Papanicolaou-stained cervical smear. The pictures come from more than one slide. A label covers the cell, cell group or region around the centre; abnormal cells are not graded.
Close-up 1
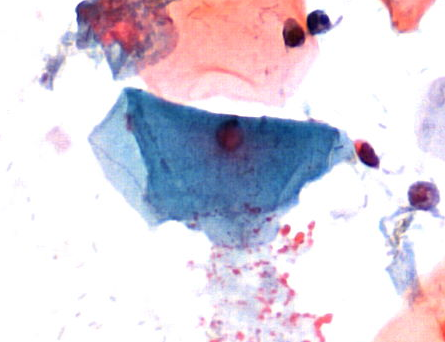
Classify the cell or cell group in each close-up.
Seen here: no epithelial abnormality (NILM).
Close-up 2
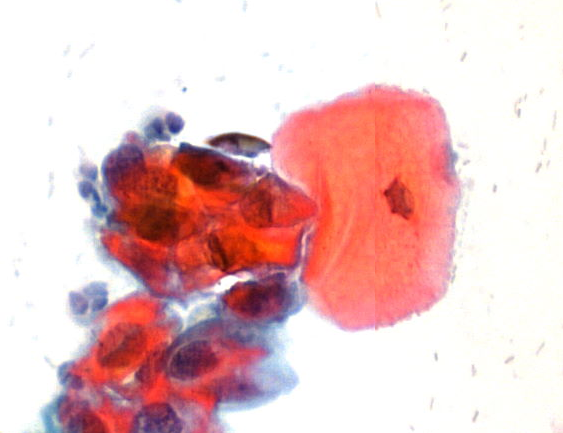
Seen here: epithelial cell abnormality.
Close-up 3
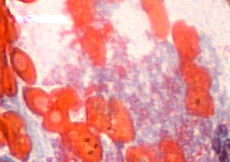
Classified as unsuitable for assessment.
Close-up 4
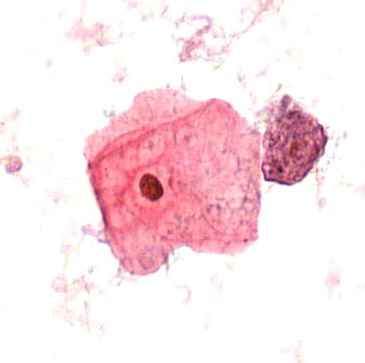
Interpretation: no epithelial abnormality (NILM).
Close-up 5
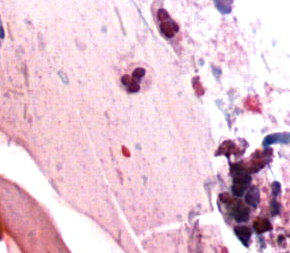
Classified as unsuitable for assessment.
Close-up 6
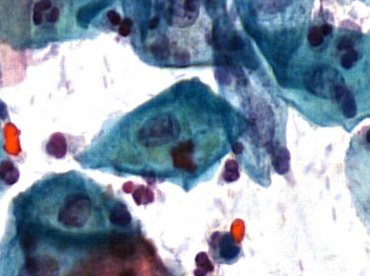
Seen here: epithelial cell abnormality.